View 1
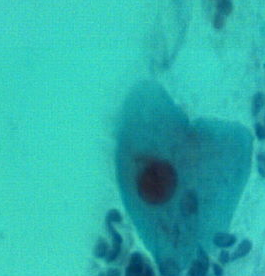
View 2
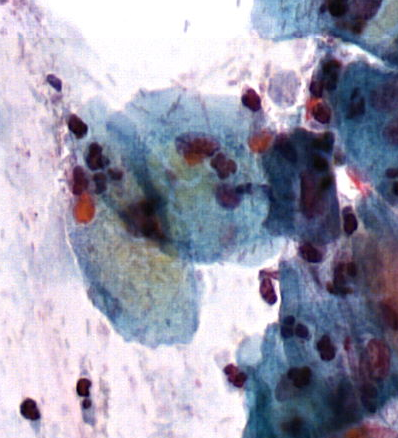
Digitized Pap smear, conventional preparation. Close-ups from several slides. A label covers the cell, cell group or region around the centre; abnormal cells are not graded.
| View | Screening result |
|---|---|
| 1 | normal, NILM |
| 2 | normal, NILM |